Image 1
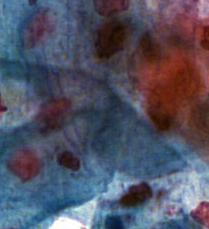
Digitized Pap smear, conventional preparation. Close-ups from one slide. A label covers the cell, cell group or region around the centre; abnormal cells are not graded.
Interpretation: no epithelial abnormality (NILM).
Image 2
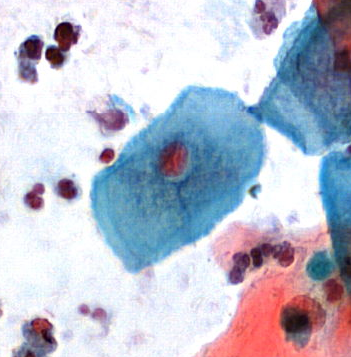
No epithelial abnormality (NILM).
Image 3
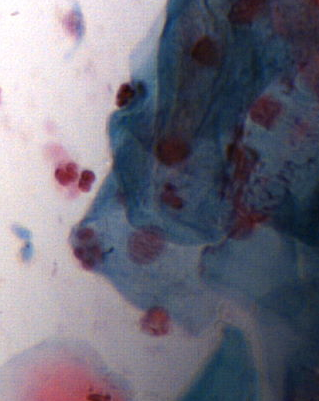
No epithelial abnormality (NILM).